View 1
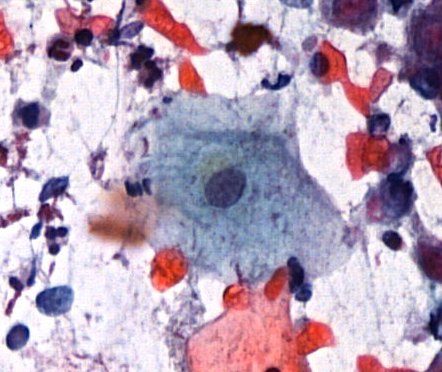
Digitized Pap smear, conventional preparation.
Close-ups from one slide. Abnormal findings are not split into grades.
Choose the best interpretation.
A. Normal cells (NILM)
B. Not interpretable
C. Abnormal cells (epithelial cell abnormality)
A. Normal cells (NILM)
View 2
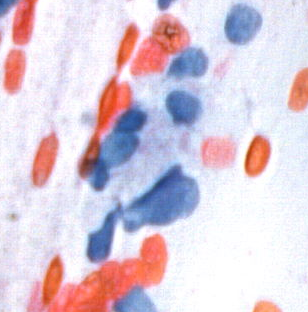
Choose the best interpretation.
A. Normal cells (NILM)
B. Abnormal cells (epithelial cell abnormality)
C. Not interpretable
A. Normal cells (NILM)
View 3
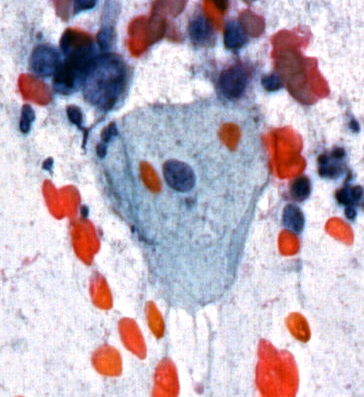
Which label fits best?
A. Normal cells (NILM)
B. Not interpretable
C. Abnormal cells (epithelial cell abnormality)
A. Normal cells (NILM)